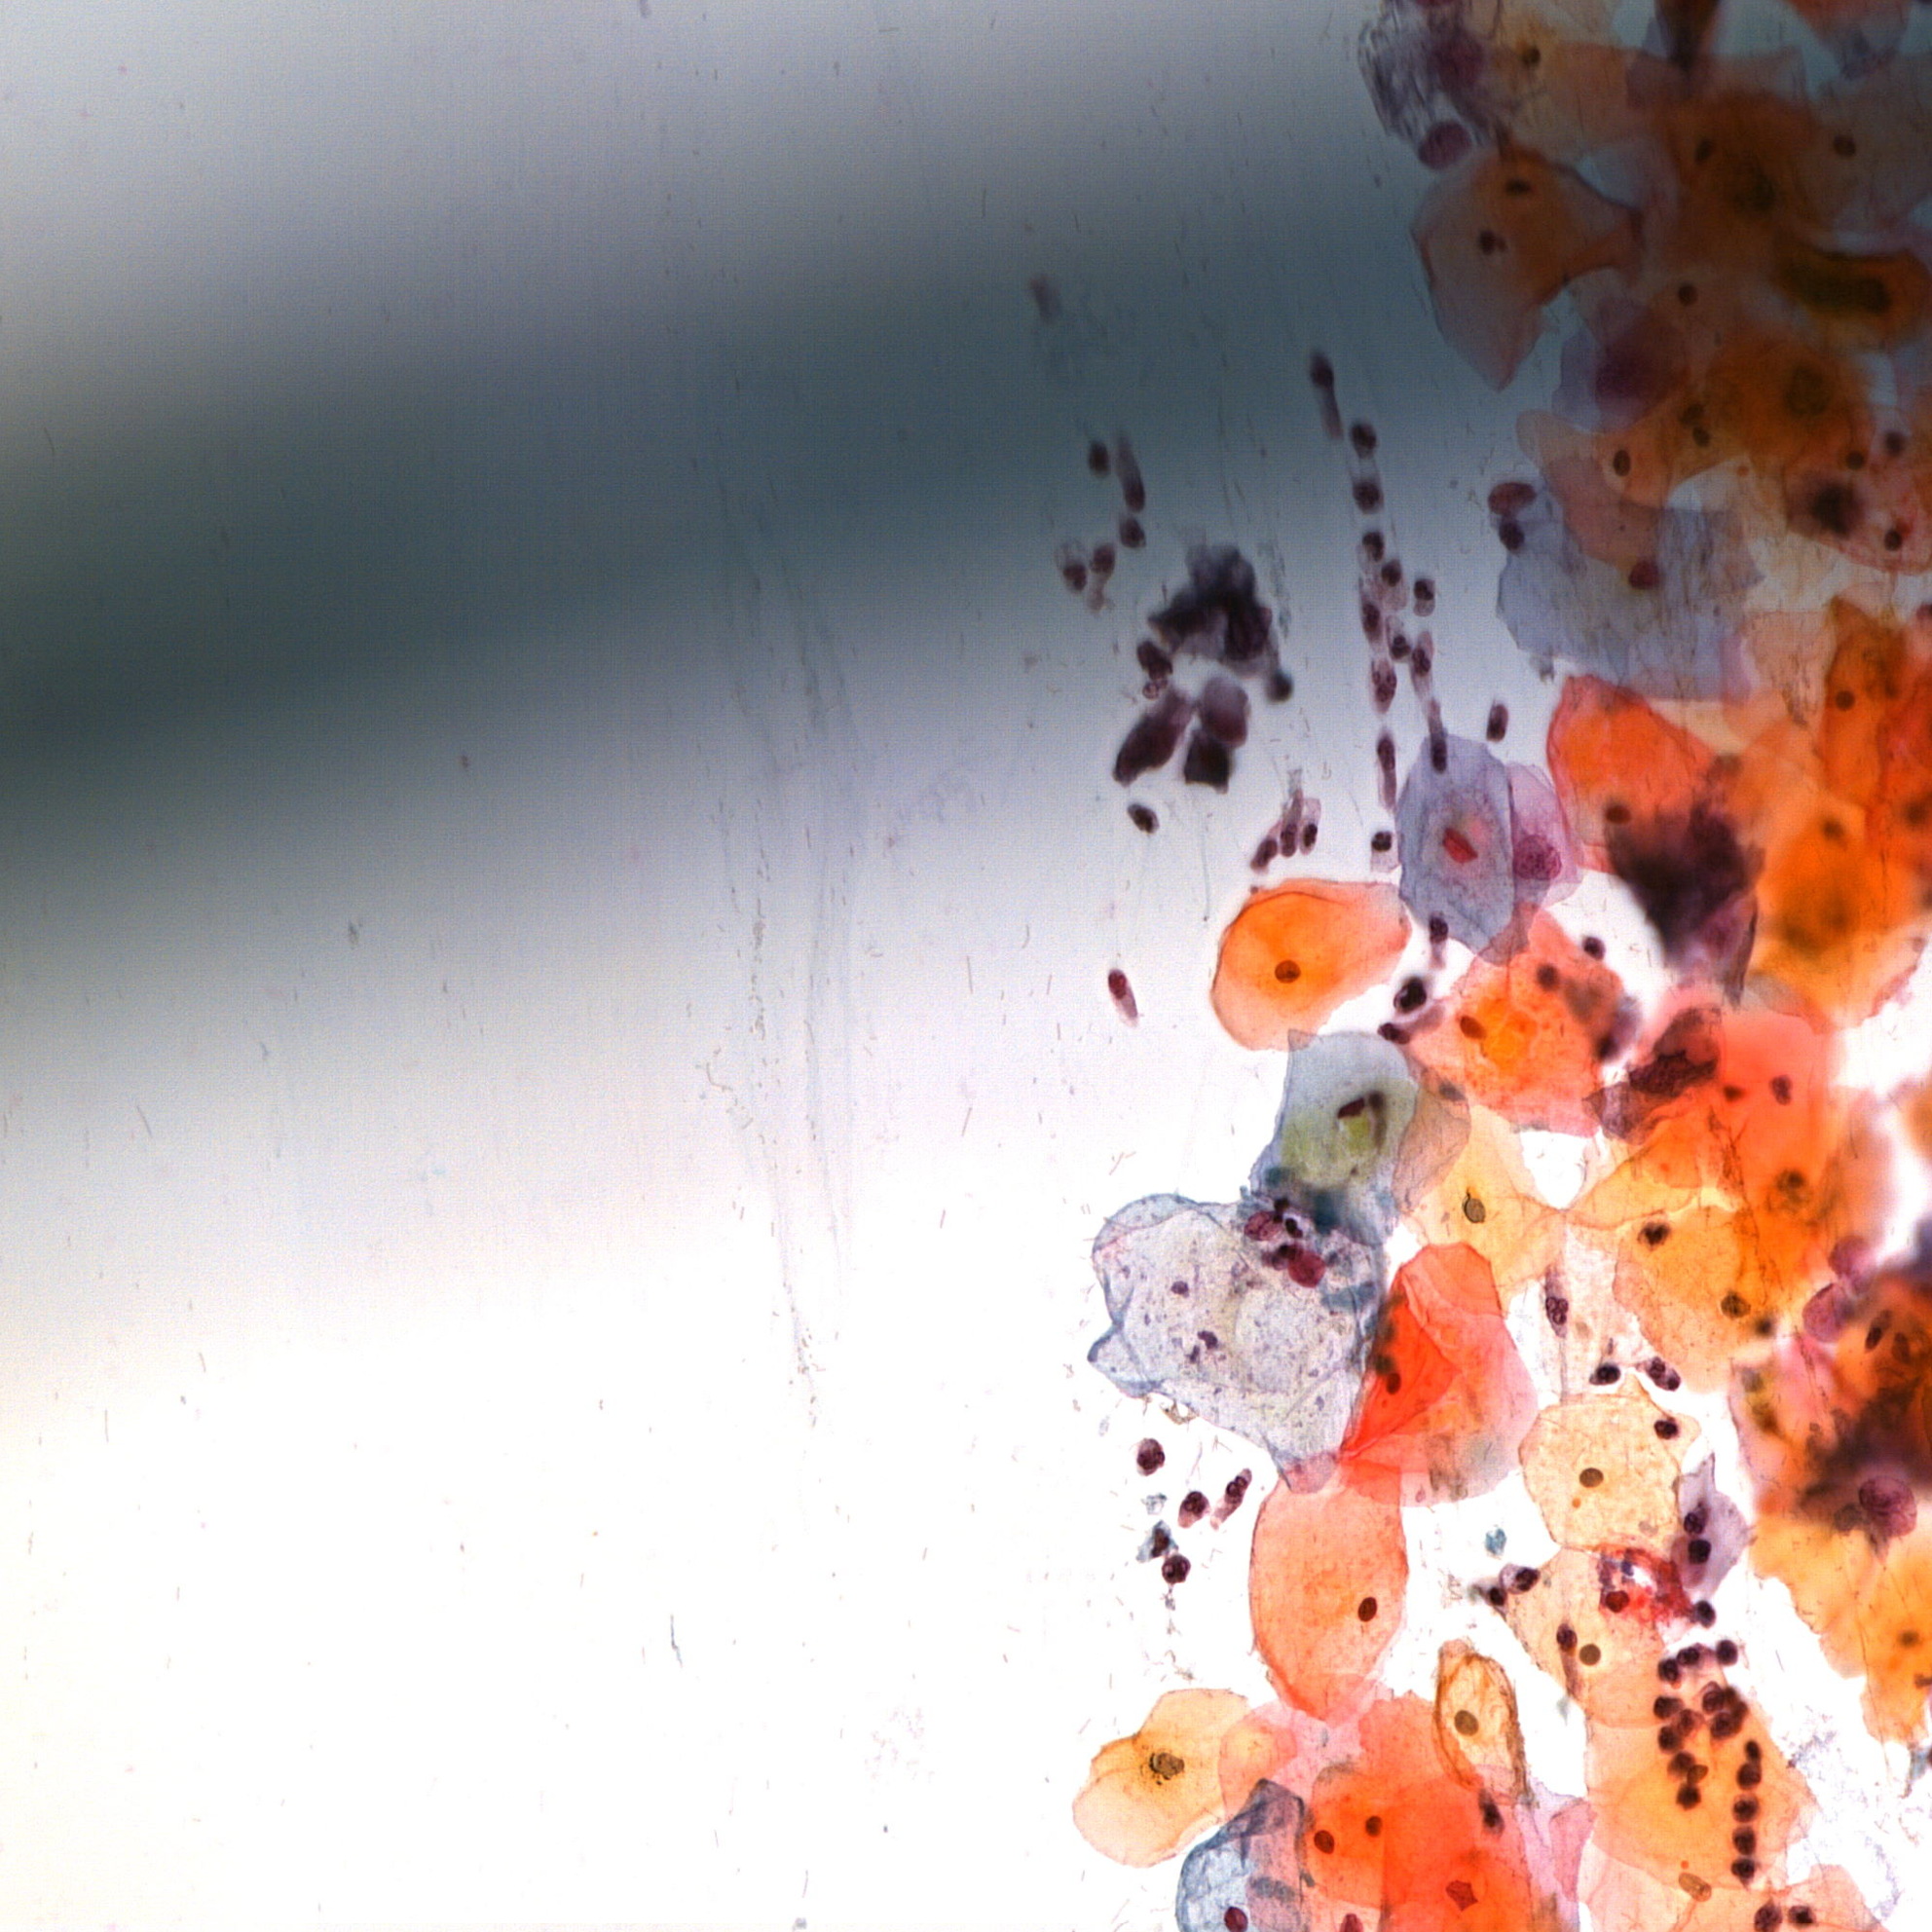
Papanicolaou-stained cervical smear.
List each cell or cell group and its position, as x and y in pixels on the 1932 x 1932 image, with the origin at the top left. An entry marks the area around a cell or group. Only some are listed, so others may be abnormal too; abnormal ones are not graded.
Normal, NILM at x=1797, y=668
Abnormal epithelial cells at x=1693, y=901
Normal, NILM at x=1349, y=1158